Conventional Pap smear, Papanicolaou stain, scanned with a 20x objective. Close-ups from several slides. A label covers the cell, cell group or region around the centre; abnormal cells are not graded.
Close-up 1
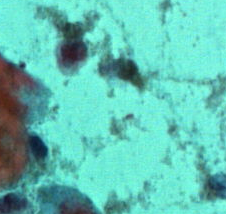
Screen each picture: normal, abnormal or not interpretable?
Classified as unsuitable for assessment.
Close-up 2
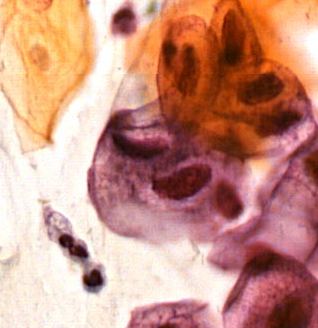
Epithelial cell abnormality.
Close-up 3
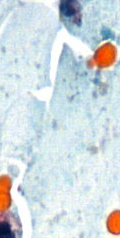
Classified as epithelial cell abnormality.